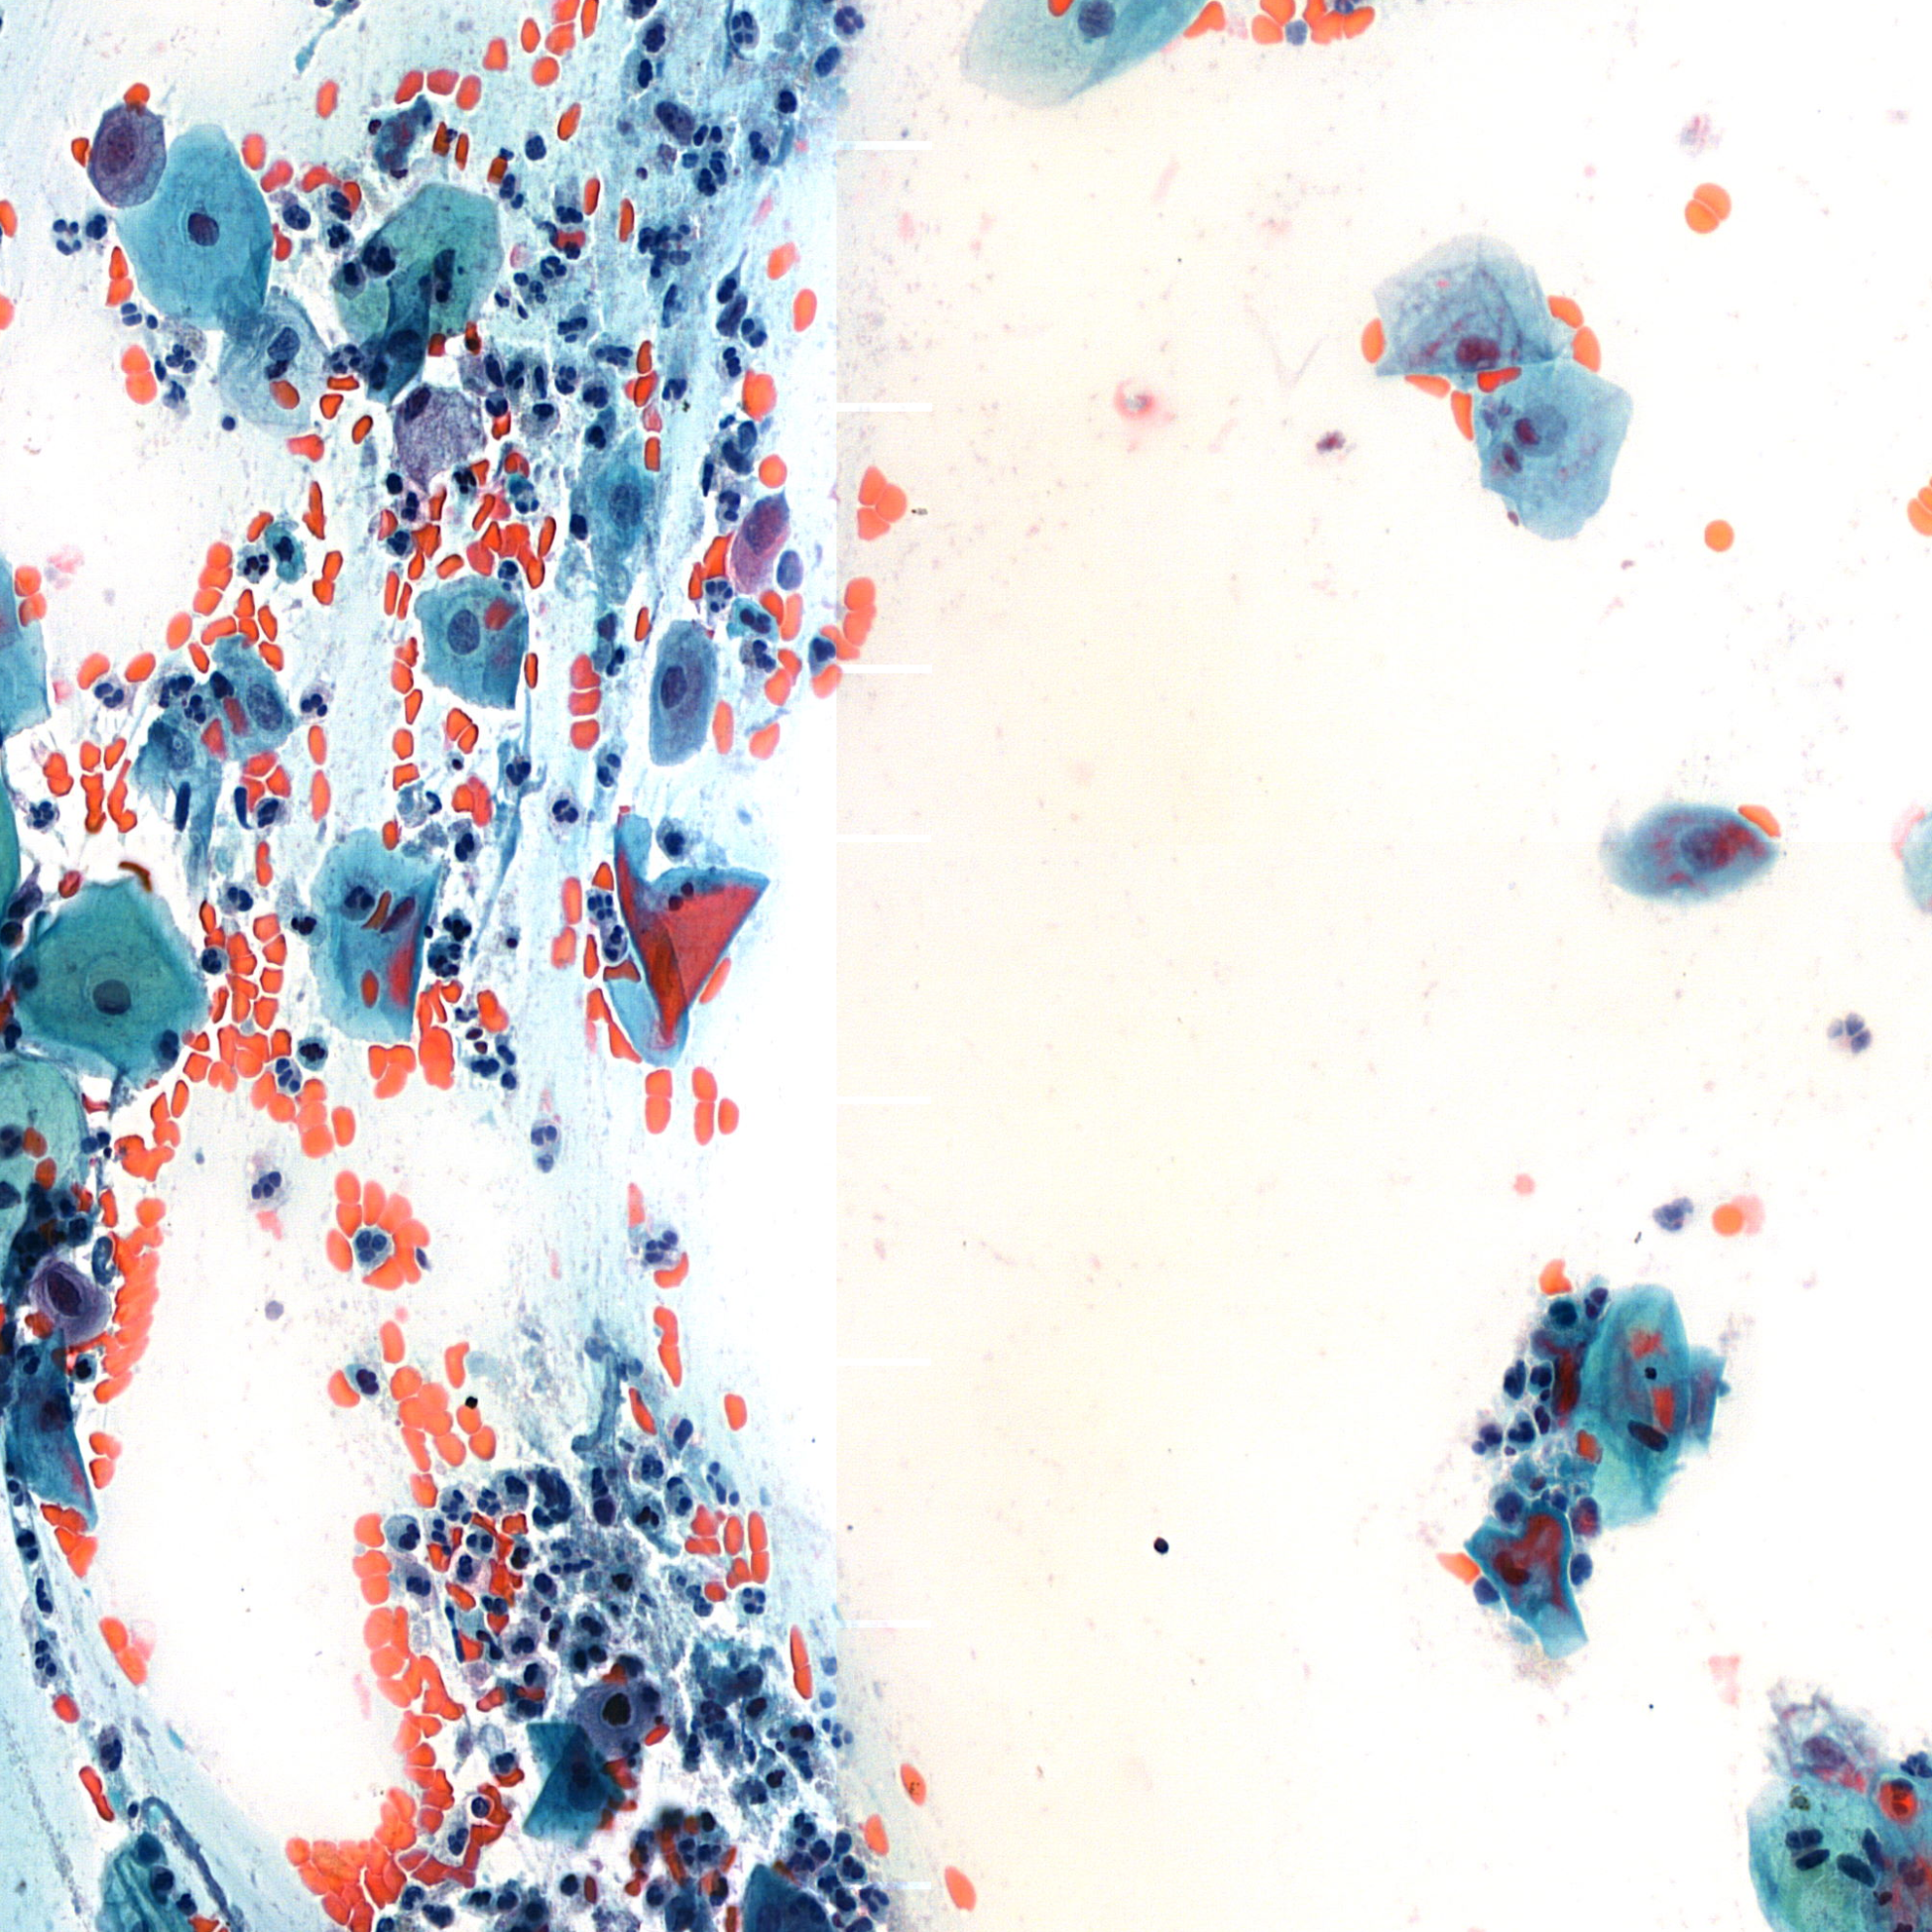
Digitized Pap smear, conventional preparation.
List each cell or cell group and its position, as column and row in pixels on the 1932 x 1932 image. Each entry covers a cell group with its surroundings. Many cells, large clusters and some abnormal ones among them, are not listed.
Abnormal epithelial cells: column 42, row 1427
Normal, NILM: column 1122, row 37; column 201, row 269; column 415, row 294; column 609, row 522; column 479, row 641; column 686, row 690; column 215, row 729; column 124, row 980; column 1616, row 1404; column 1822, row 1793